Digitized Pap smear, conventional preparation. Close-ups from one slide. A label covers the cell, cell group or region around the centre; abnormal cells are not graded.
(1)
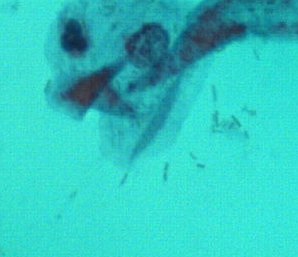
Screening result: not suitable for evaluation
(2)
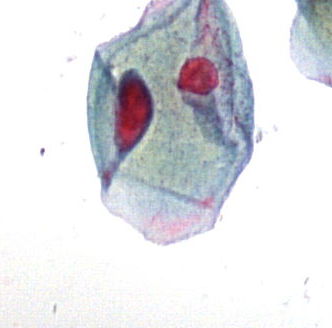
Screening result: not suitable for evaluation
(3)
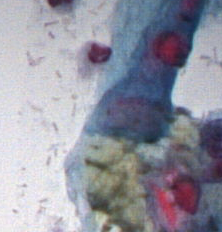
Screening result: not suitable for evaluation
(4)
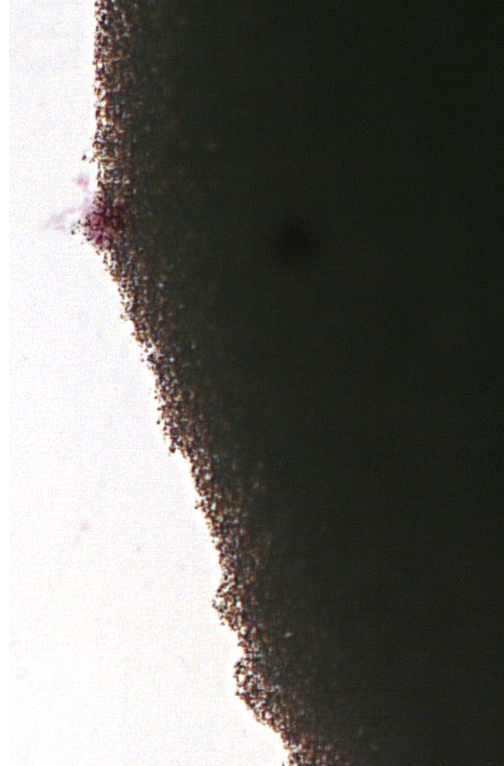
Screening result: not suitable for evaluation
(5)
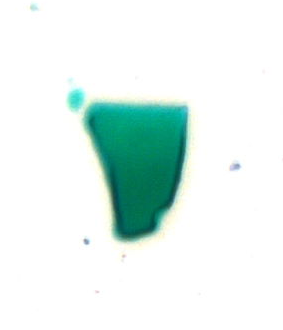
Screening result: not suitable for evaluation
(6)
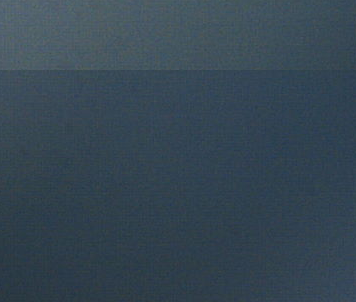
Screening result: not suitable for evaluation
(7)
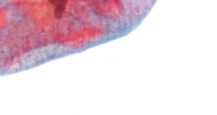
Screening result: not suitable for evaluation
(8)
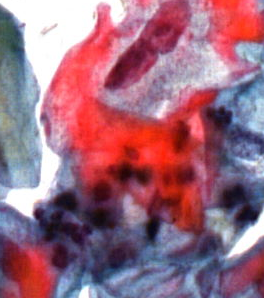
Screening result: not suitable for evaluation